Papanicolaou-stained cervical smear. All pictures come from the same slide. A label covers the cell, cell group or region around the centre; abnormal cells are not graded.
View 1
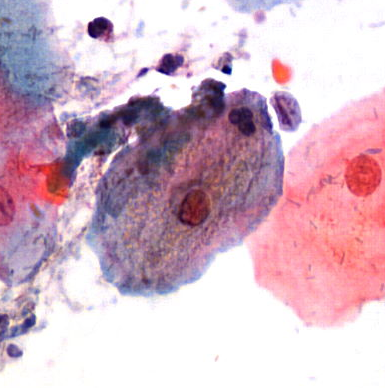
Screening result: normal cells (NILM)
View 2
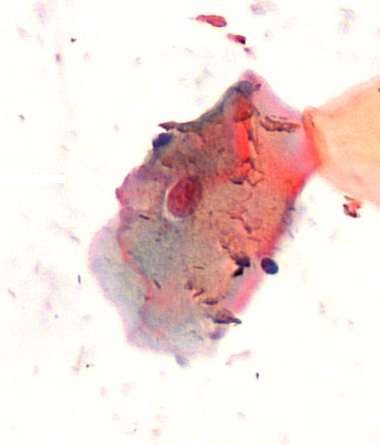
Screening result: normal cells (NILM)
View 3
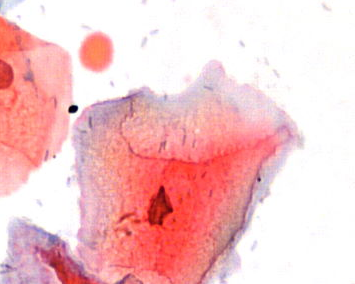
Screening result: normal cells (NILM)
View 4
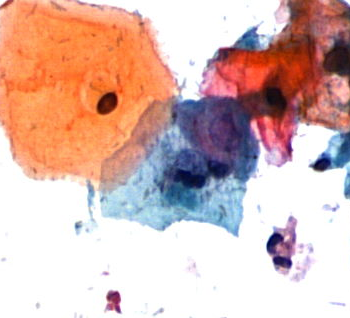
Screening result: normal cells (NILM)
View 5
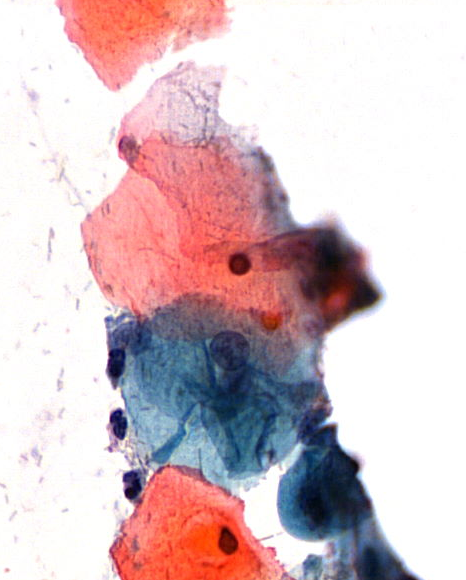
Screening result: normal cells (NILM)
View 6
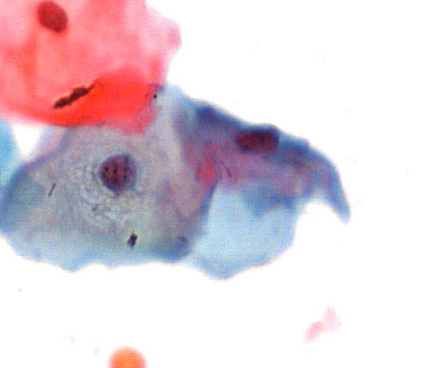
Screening result: normal cells (NILM)
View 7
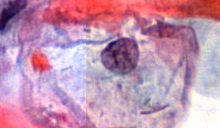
Screening result: normal cells (NILM)
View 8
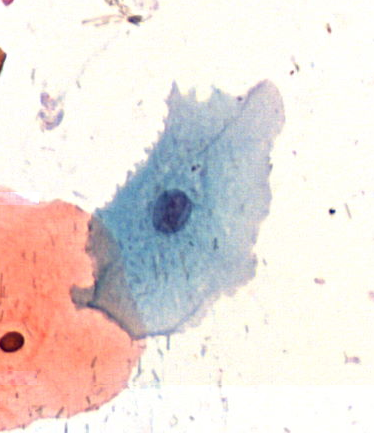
Screening result: normal cells (NILM)